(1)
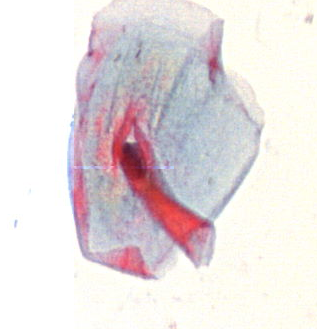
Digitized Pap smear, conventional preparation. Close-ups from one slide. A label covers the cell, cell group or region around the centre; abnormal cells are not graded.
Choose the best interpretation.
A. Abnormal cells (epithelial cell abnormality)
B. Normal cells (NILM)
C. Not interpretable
B. Normal cells (NILM)
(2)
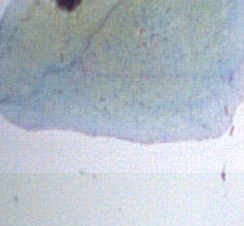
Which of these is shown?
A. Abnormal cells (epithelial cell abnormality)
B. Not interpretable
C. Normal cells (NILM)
B. Not interpretable